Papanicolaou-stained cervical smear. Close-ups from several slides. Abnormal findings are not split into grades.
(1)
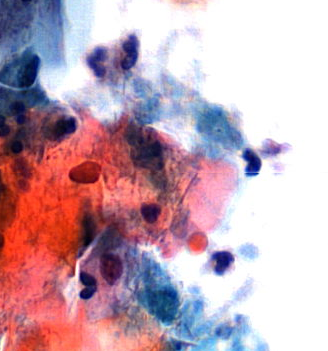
Screening result: no epithelial abnormality (NILM)
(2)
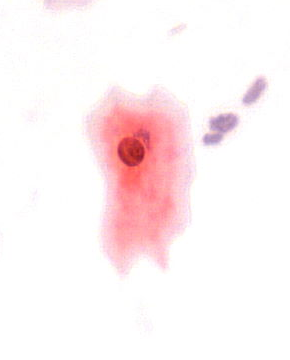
Screening result: no epithelial abnormality (NILM)
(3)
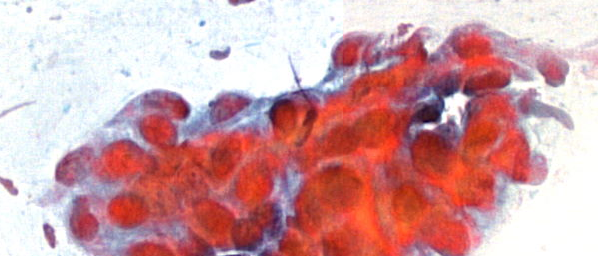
Screening result: no epithelial abnormality (NILM)
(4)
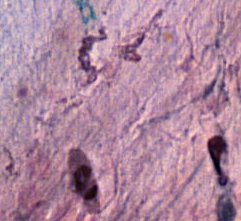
Screening result: not suitable for evaluation
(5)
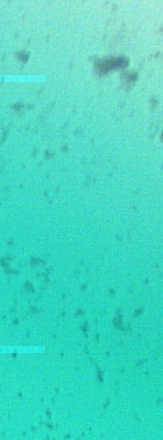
Screening result: not suitable for evaluation